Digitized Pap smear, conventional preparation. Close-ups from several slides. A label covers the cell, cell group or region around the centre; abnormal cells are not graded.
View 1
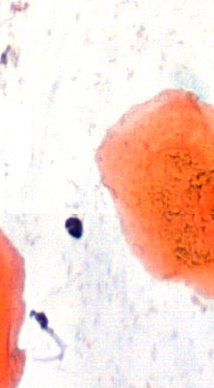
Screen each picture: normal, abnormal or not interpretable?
Not interpretable.
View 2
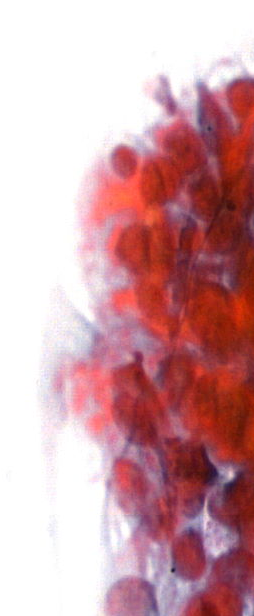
Abnormal cells (epithelial cell abnormality).